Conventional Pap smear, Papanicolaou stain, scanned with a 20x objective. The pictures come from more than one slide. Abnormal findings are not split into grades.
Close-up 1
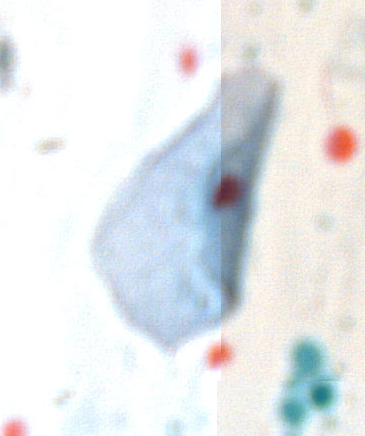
Seen here: not suitable for evaluation.
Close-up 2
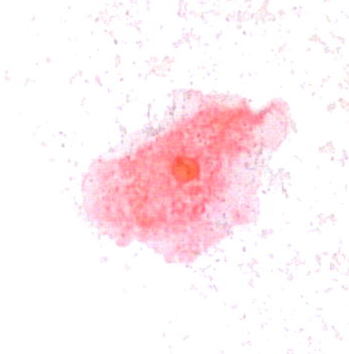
Not suitable for evaluation.
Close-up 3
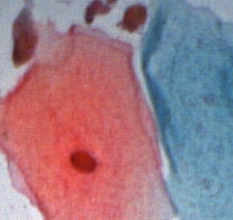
Seen here: normal, NILM.
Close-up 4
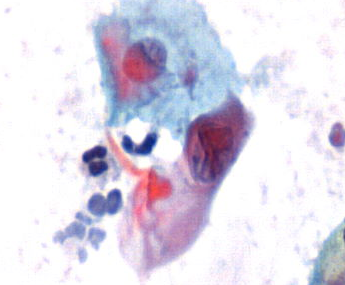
Classified as abnormal cells (epithelial cell abnormality).
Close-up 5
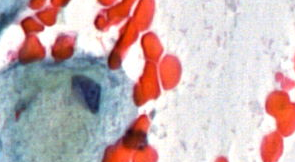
Classified as normal, NILM.
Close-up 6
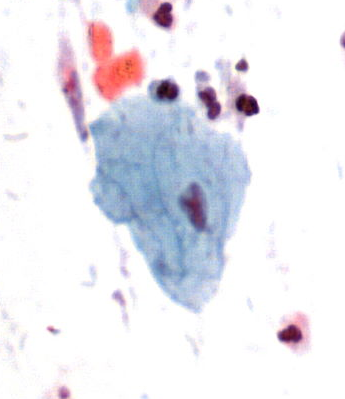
Interpretation: normal, NILM.
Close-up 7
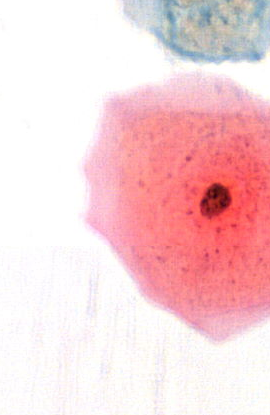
Seen here: normal, NILM.
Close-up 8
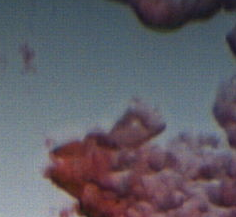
Read as not suitable for evaluation.